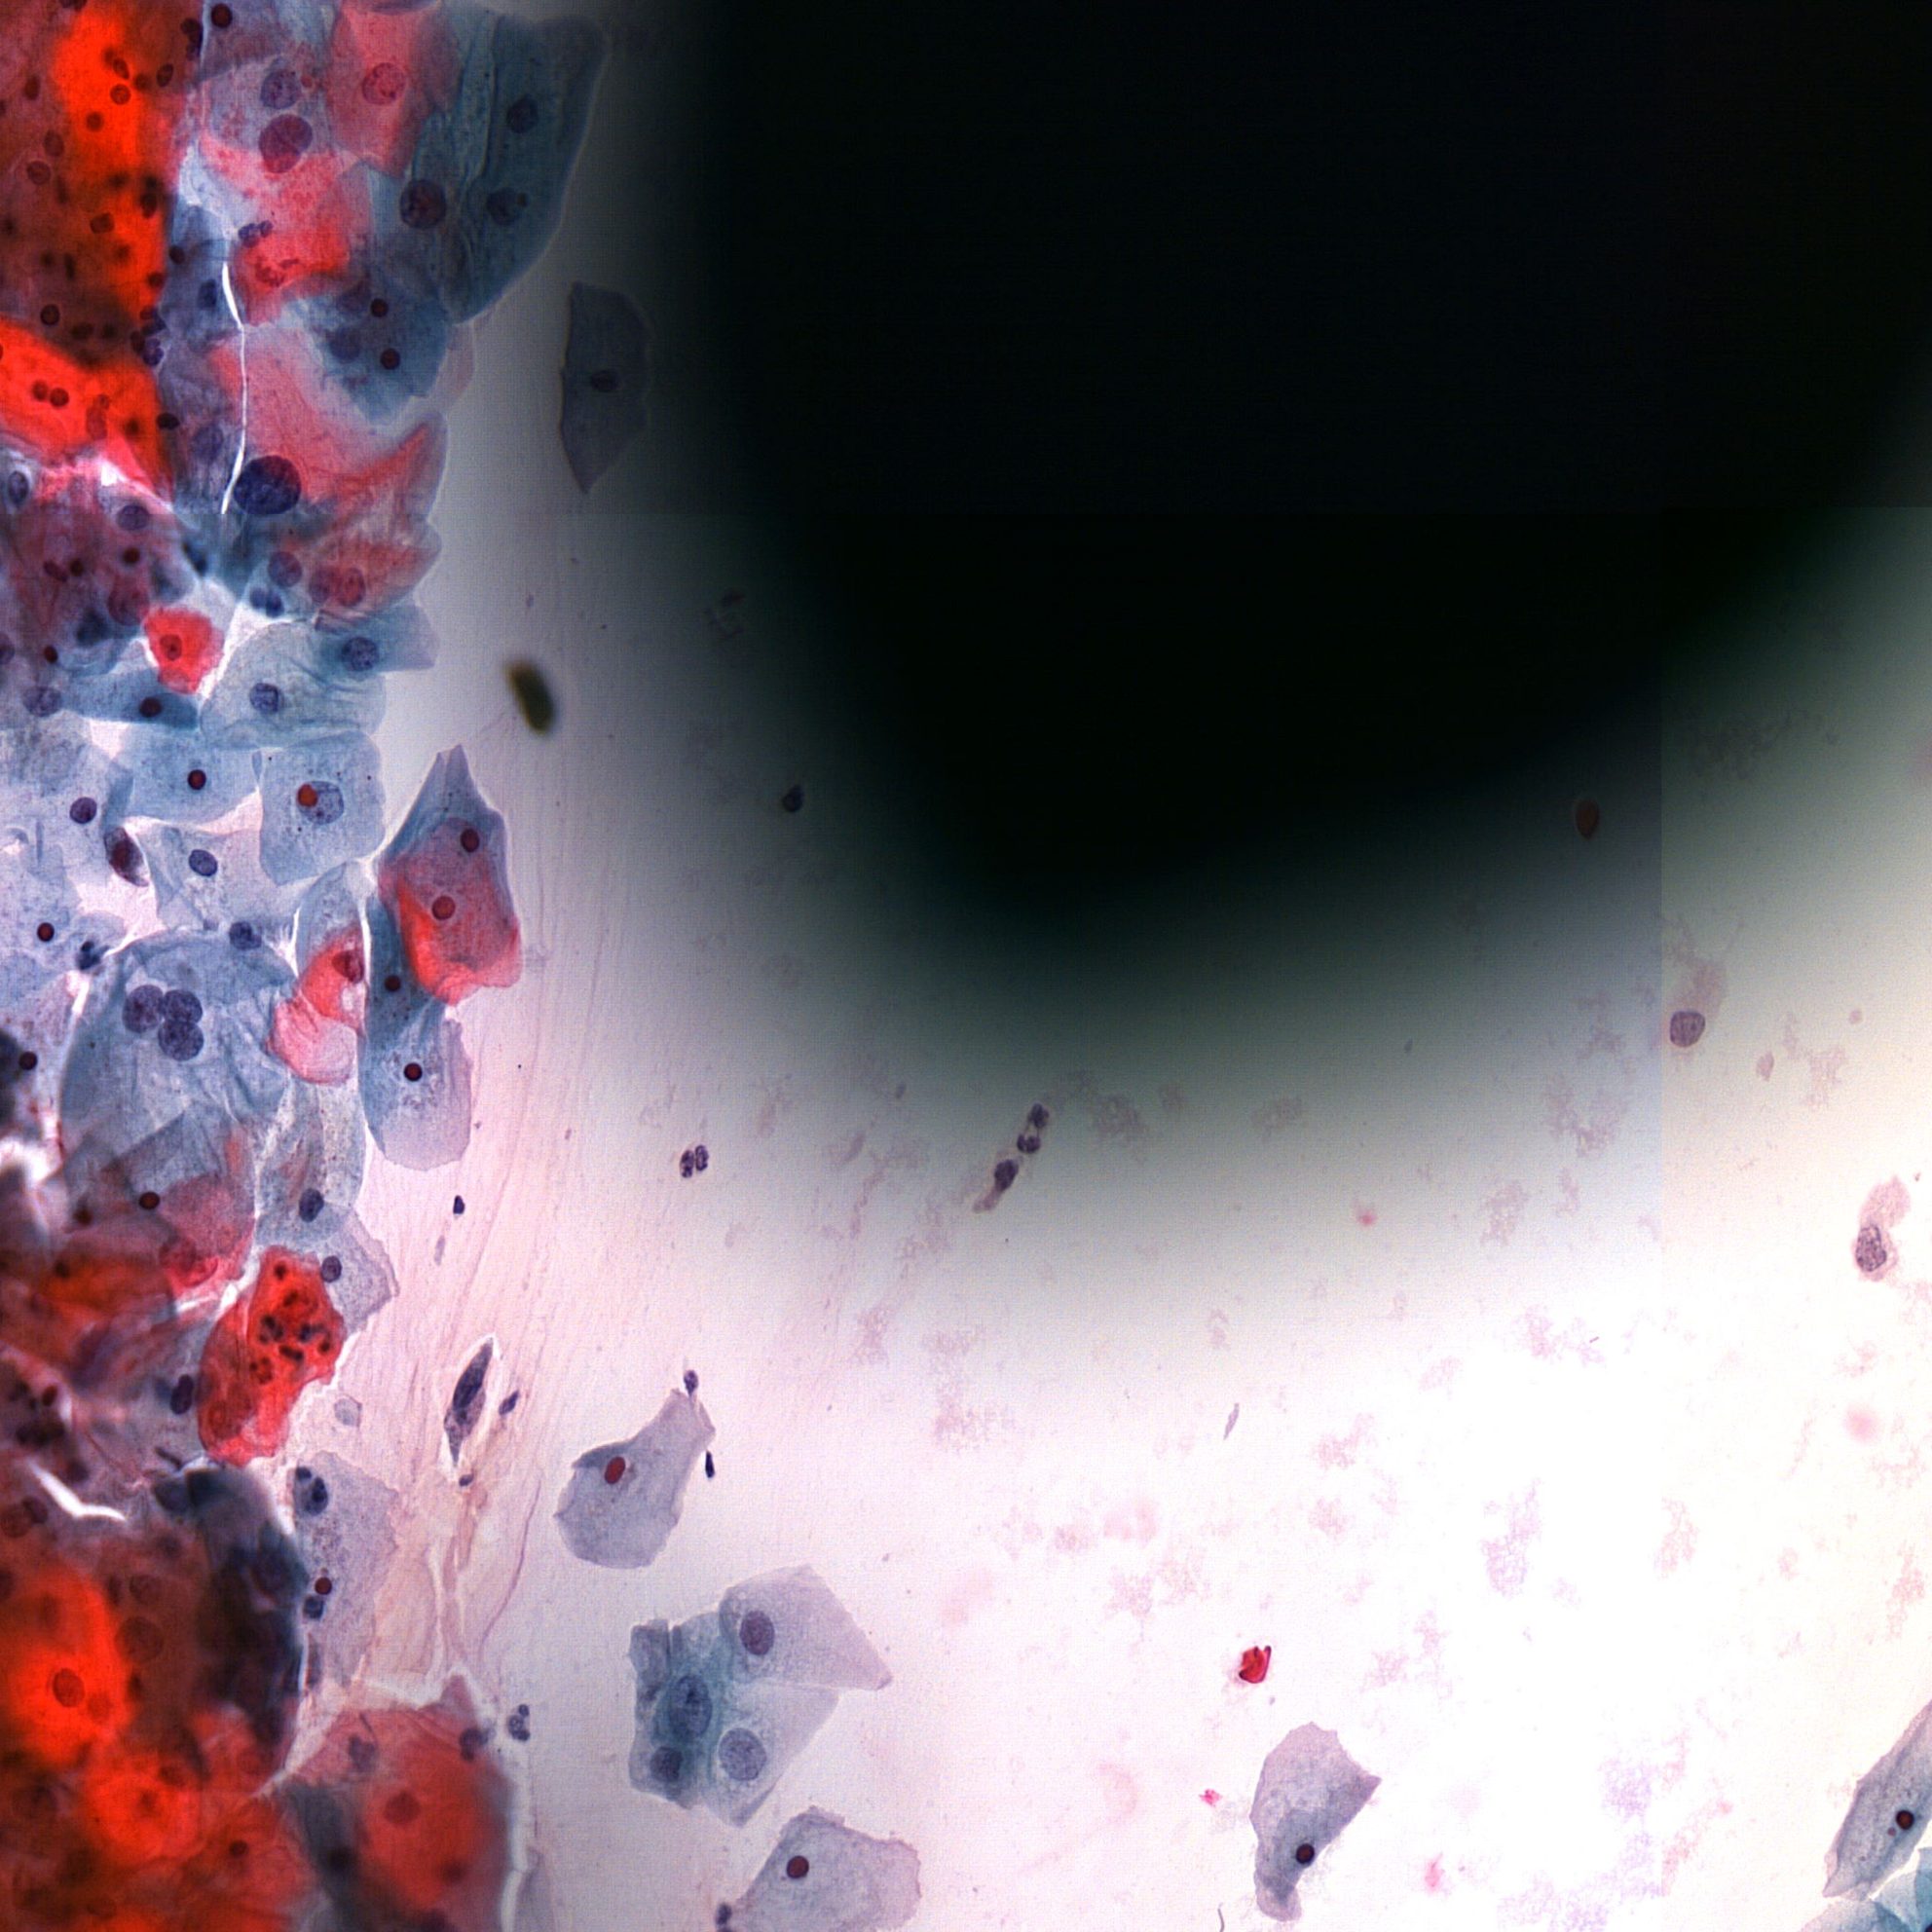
Conventional Pap smear, Papanicolaou stain, scanned with a 20x objective.
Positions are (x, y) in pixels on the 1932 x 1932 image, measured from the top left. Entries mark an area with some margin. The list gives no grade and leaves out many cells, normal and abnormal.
- (412, 67): abnormal cells (epithelial cell abnormality)
- (83, 1056): normal cells (NILM)
- (261, 1361): normal cells (NILM)
- (638, 1484): normal cells (NILM)
- (682, 1697): normal cells (NILM)
- (424, 1793): normal cells (NILM)